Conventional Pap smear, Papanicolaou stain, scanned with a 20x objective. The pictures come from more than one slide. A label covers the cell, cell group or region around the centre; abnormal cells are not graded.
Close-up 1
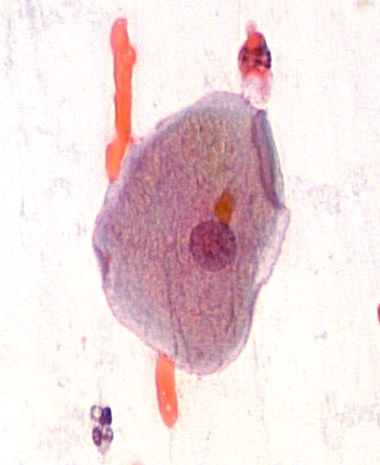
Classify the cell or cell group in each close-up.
Normal cells (NILM).
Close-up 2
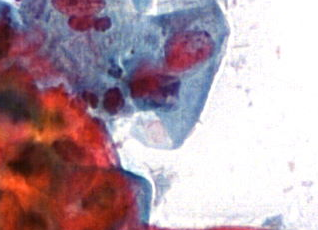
Seen here: abnormal cells (epithelial cell abnormality).
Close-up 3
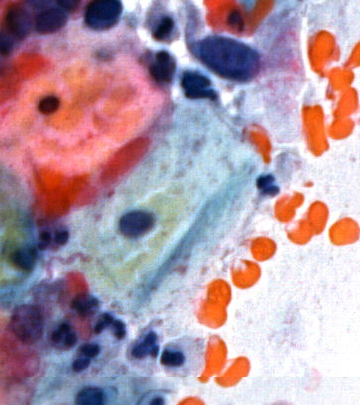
Normal cells (NILM).
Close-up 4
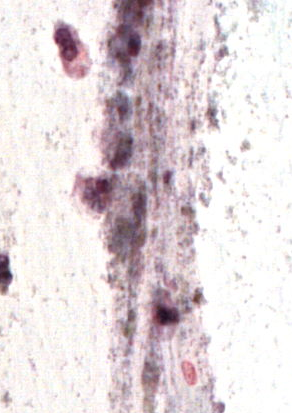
Seen here: unsuitable for assessment.
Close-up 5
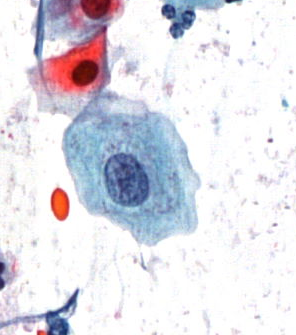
Seen here: abnormal cells (epithelial cell abnormality).
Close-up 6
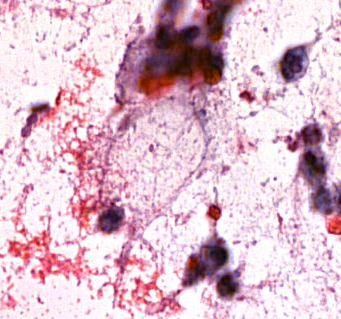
Seen here: unsuitable for assessment.